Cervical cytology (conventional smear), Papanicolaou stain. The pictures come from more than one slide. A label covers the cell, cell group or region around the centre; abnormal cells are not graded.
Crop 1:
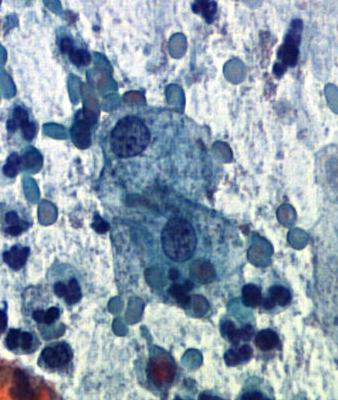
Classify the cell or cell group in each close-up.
Classified as normal, NILM.
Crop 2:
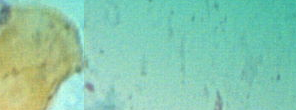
Read as not suitable for evaluation.
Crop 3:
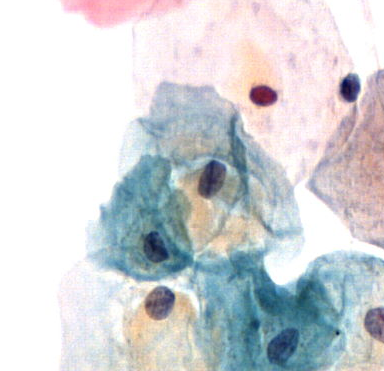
Normal, NILM.
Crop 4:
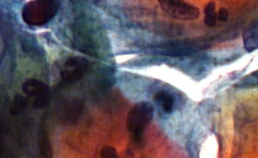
Not suitable for evaluation.
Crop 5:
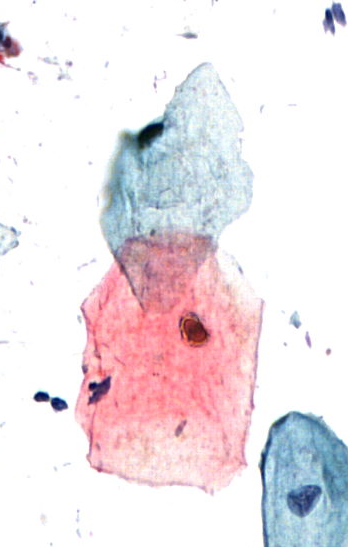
Interpretation: normal, NILM.
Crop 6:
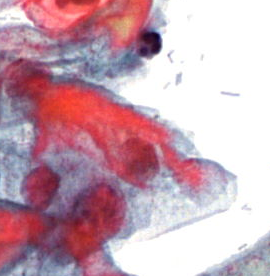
Interpretation: epithelial cell abnormality.
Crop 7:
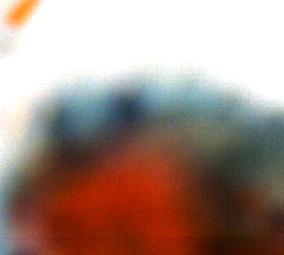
Classified as not suitable for evaluation.
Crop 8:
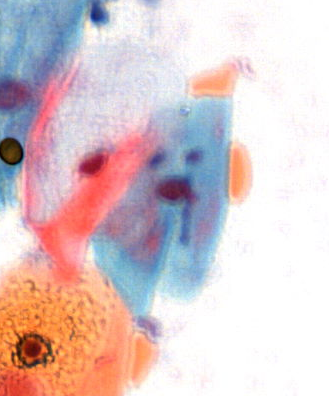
Read as not suitable for evaluation.